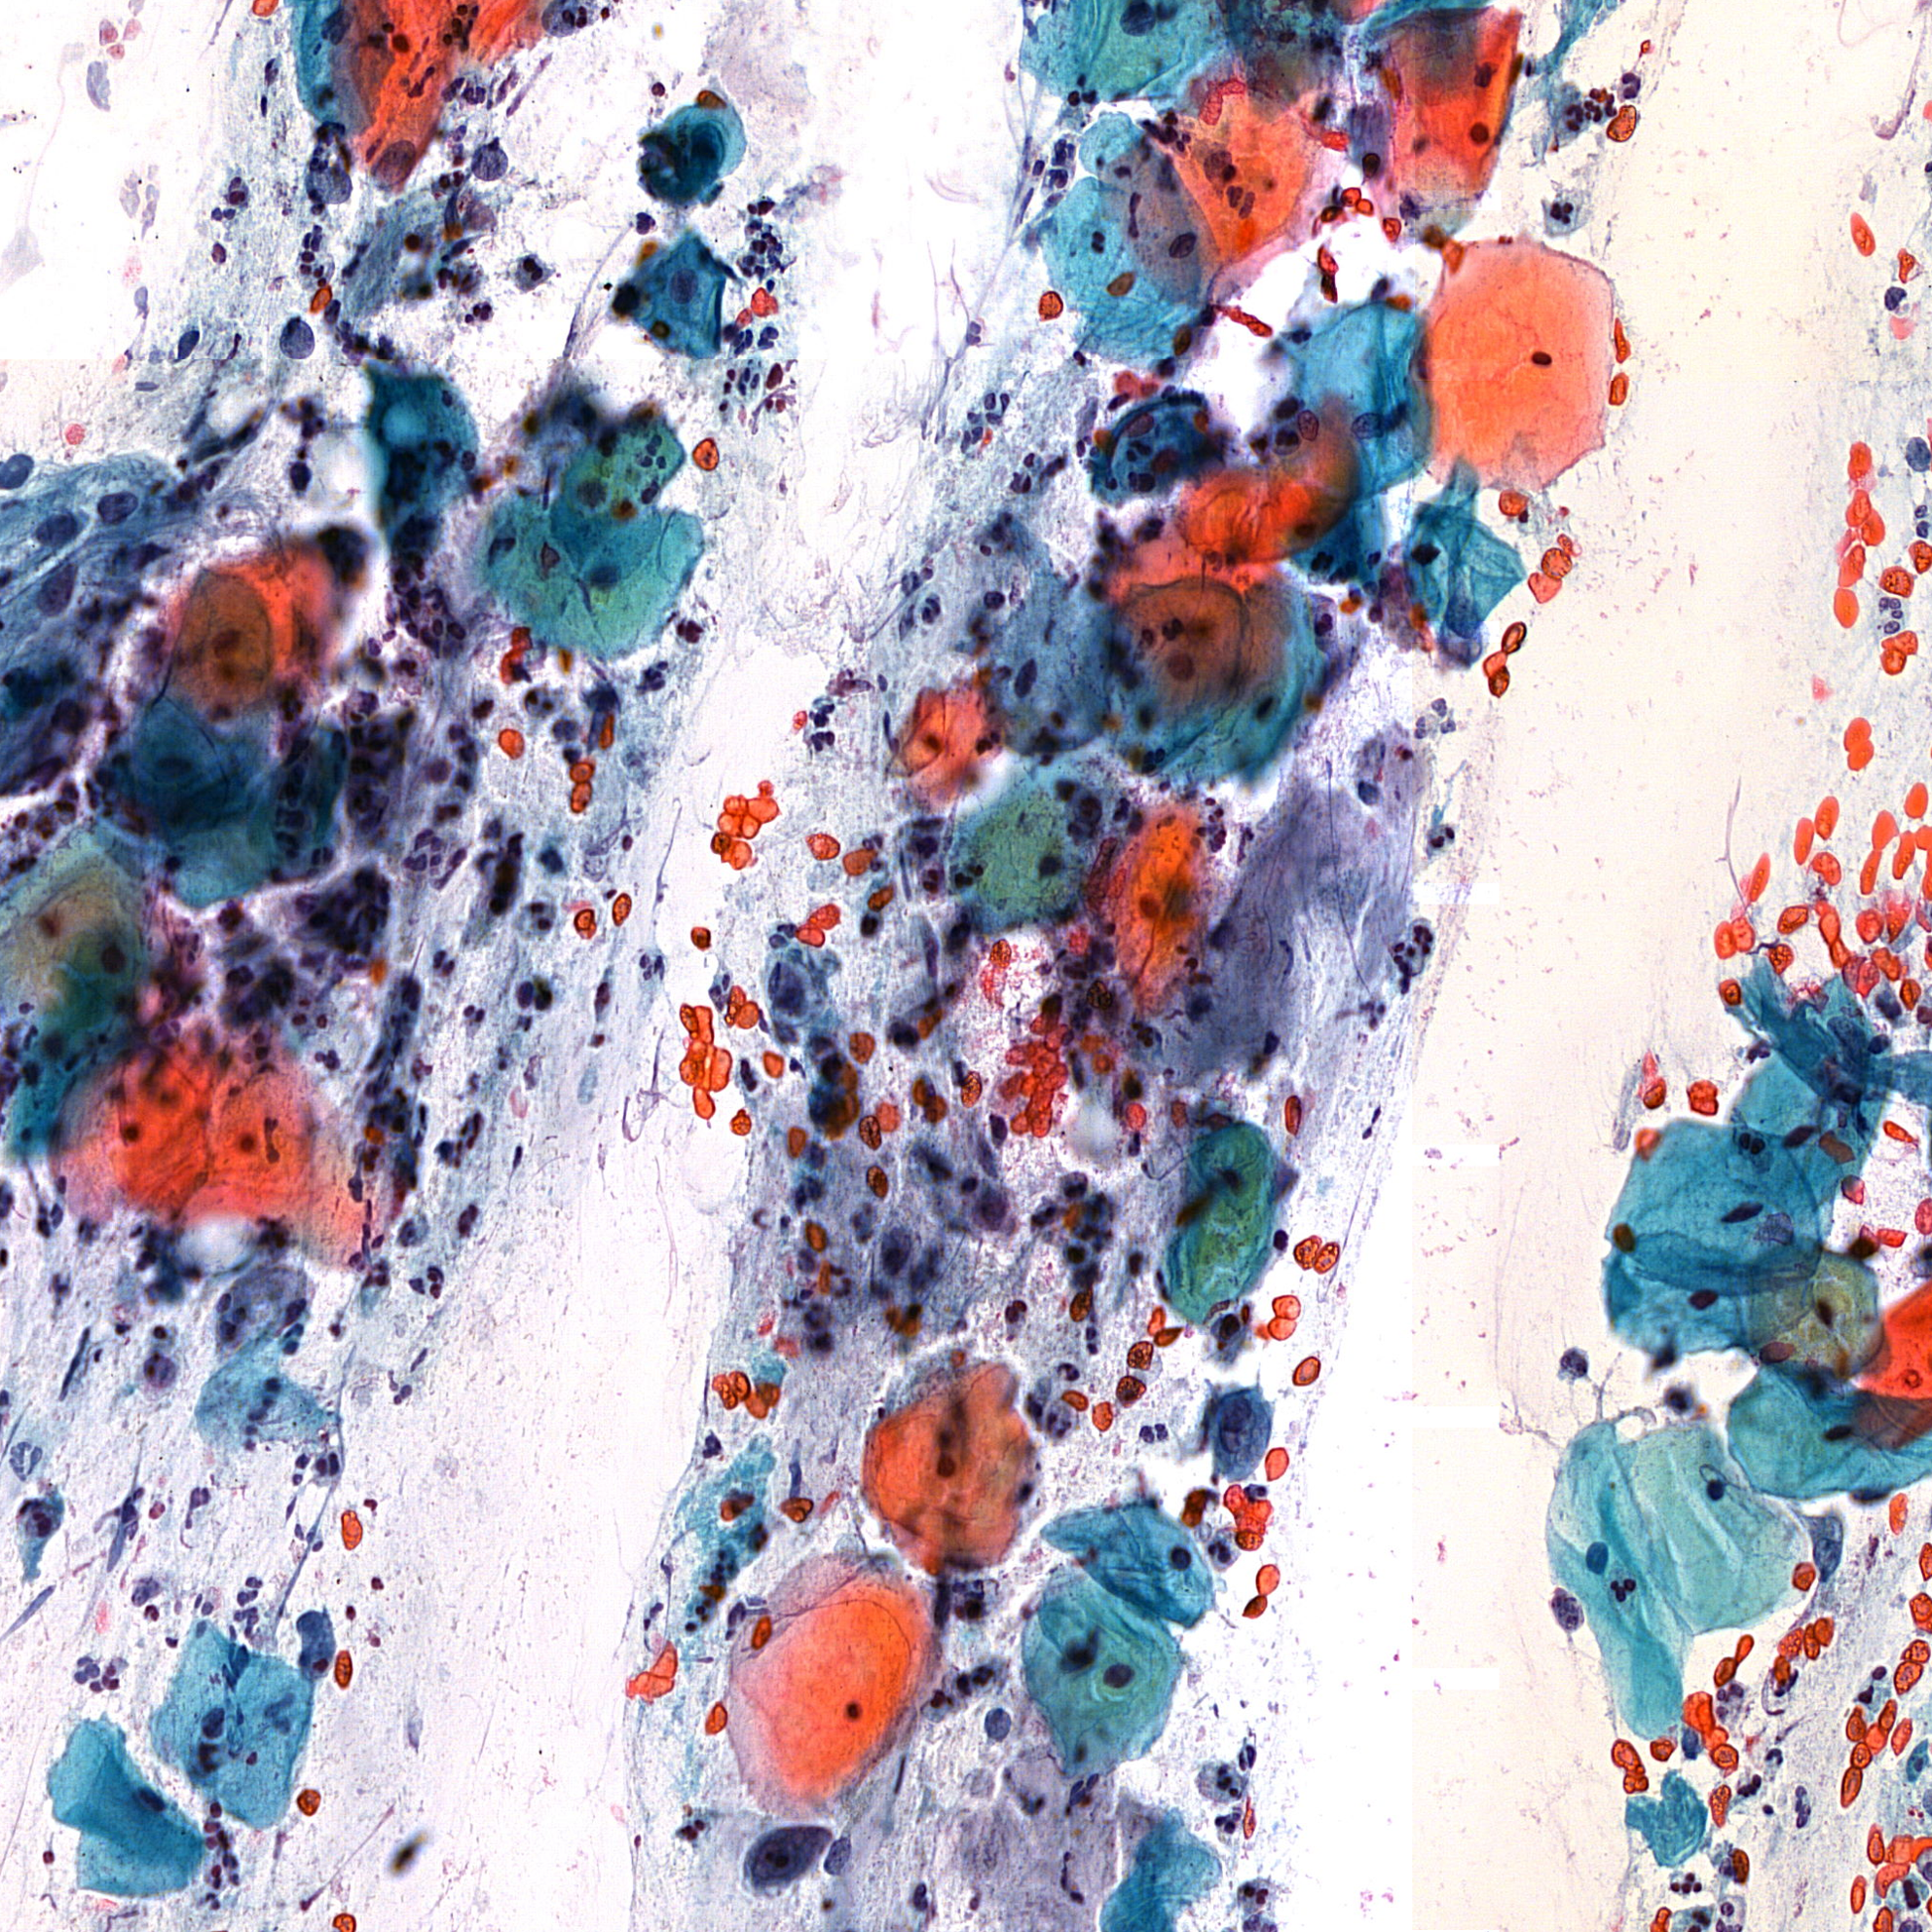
Conventional Pap smear, Papanicolaou stain, scanned with a 20x objective.
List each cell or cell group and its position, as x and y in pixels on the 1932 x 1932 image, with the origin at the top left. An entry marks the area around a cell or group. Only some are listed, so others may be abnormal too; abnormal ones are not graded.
Epithelial cell abnormality: x=701, y=151; x=811, y=1006
Negative for intraepithelial lesion or malignancy (NILM): x=1442, y=157; x=674, y=305; x=1542, y=368; x=1345, y=371; x=1723, y=1165; x=1245, y=1433; x=943, y=1463; x=1109, y=1643; x=836, y=1696; x=238, y=1723; x=130, y=1801
Not interpretable: x=387, y=279; x=1174, y=413; x=422, y=454; x=43, y=710; x=226, y=1141; x=1220, y=1236